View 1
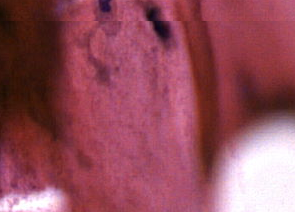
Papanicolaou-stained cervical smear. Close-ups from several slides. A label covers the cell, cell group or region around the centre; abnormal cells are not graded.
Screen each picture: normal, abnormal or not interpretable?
Read as not interpretable.
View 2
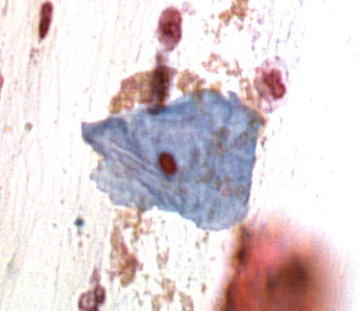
Read as normal cells (NILM).
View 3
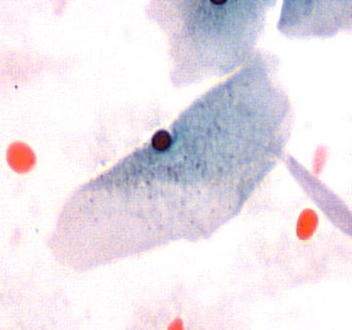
Classified as normal cells (NILM).
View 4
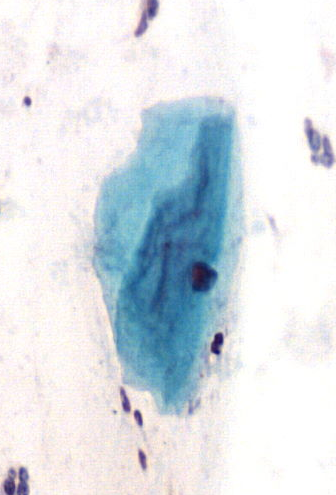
Read as normal cells (NILM).
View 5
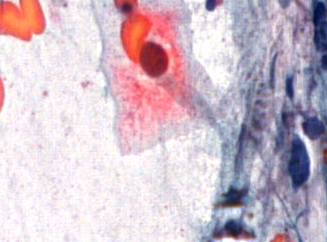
Classified as normal cells (NILM).